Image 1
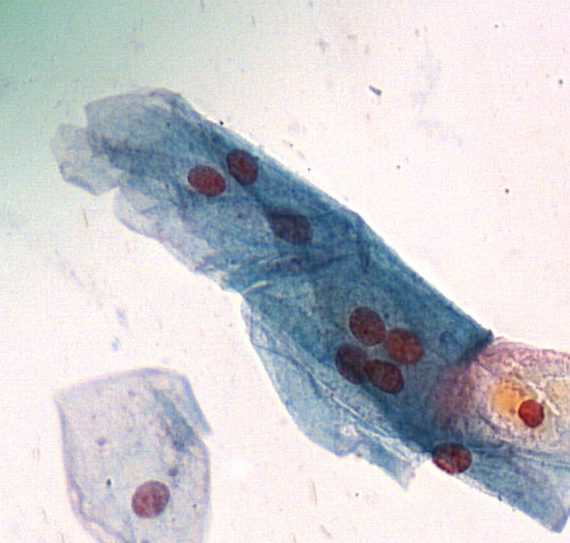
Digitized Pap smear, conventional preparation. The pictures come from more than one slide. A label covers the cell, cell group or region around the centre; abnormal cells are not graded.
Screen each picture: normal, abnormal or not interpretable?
Negative for intraepithelial lesion or malignancy (NILM).
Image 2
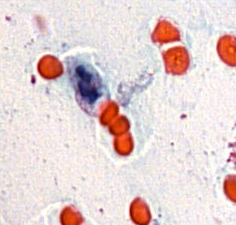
Classified as not interpretable.
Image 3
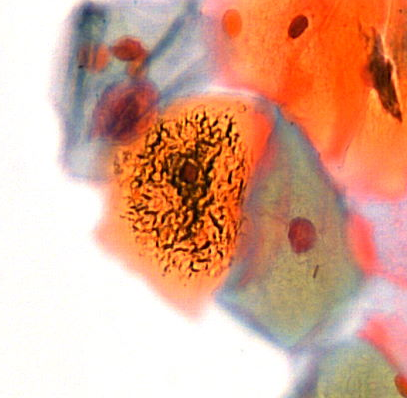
Seen here: negative for intraepithelial lesion or malignancy (NILM).
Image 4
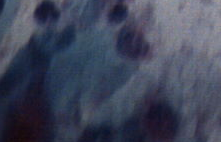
Read as not interpretable.